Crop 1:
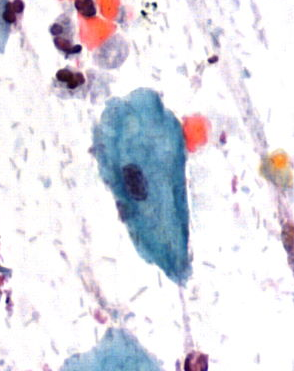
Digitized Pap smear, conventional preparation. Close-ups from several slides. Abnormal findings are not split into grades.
Classified as negative for intraepithelial lesion or malignancy (NILM).
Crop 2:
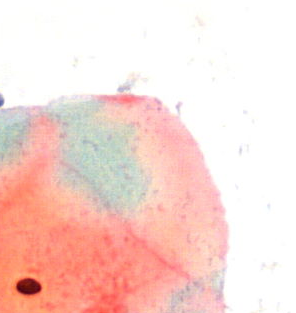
Seen here: not suitable for evaluation.
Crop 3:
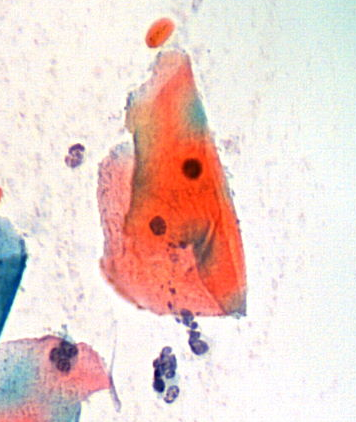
Seen here: negative for intraepithelial lesion or malignancy (NILM).
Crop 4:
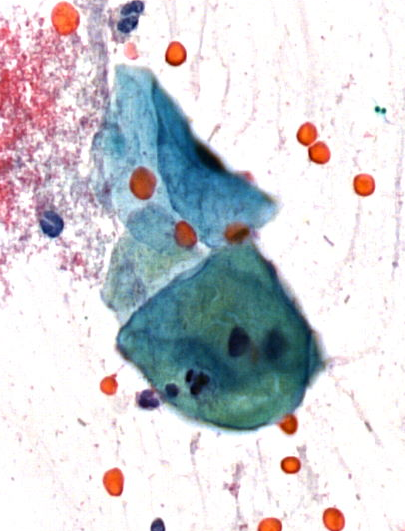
Classified as negative for intraepithelial lesion or malignancy (NILM).
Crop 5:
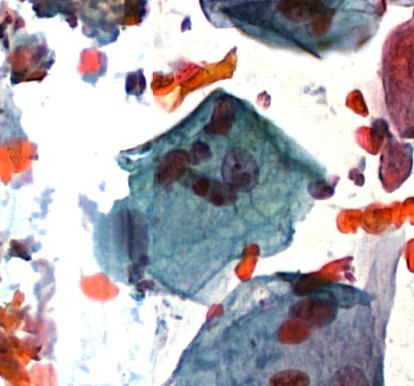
Seen here: negative for intraepithelial lesion or malignancy (NILM).